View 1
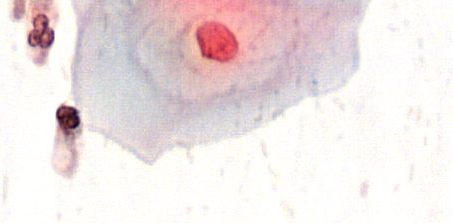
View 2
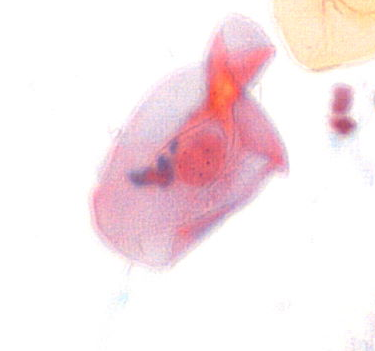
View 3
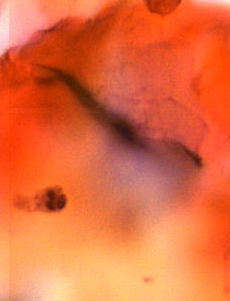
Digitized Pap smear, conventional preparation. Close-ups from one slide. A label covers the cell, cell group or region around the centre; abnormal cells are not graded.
{"view_1": "normal cells (NILM)", "view_2": "normal cells (NILM)", "view_3": "normal cells (NILM)"}